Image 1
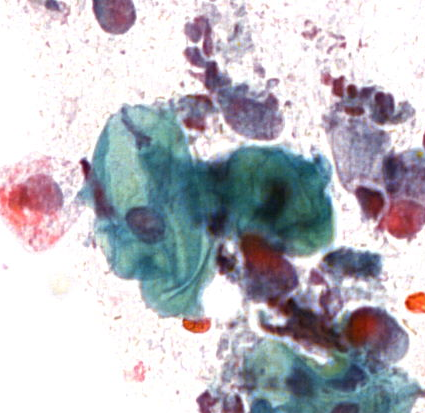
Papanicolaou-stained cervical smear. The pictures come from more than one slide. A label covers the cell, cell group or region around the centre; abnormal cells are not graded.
Screening result: normal, NILM
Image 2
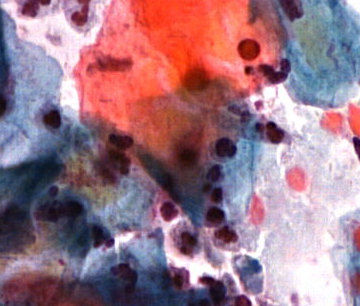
Screening result: normal, NILM
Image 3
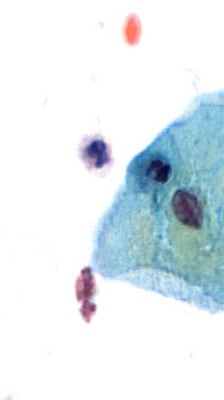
Screening result: normal, NILM
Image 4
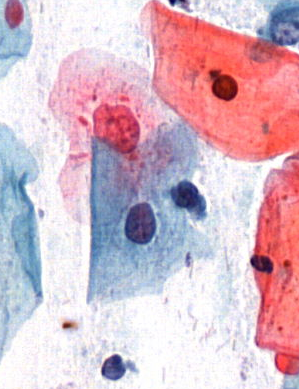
Screening result: normal, NILM